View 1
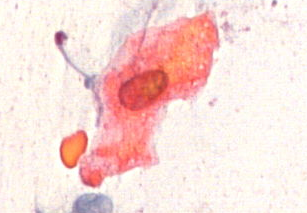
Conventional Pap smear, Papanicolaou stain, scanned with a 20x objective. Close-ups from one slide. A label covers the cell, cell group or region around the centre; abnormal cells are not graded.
{"screening_result": "abnormal cells (epithelial cell abnormality)"}
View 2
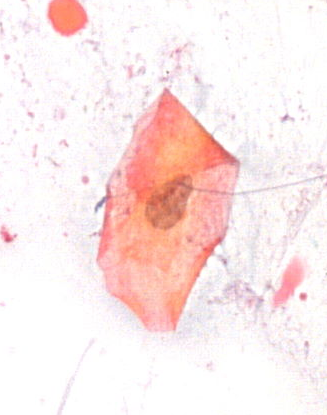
{"screening_result": "abnormal cells (epithelial cell abnormality)"}
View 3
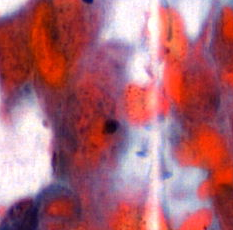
{"screening_result": "abnormal cells (epithelial cell abnormality)"}
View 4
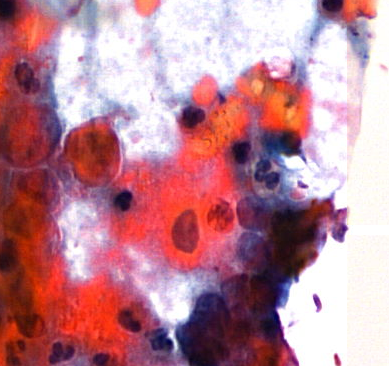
{"screening_result": "abnormal cells (epithelial cell abnormality)"}